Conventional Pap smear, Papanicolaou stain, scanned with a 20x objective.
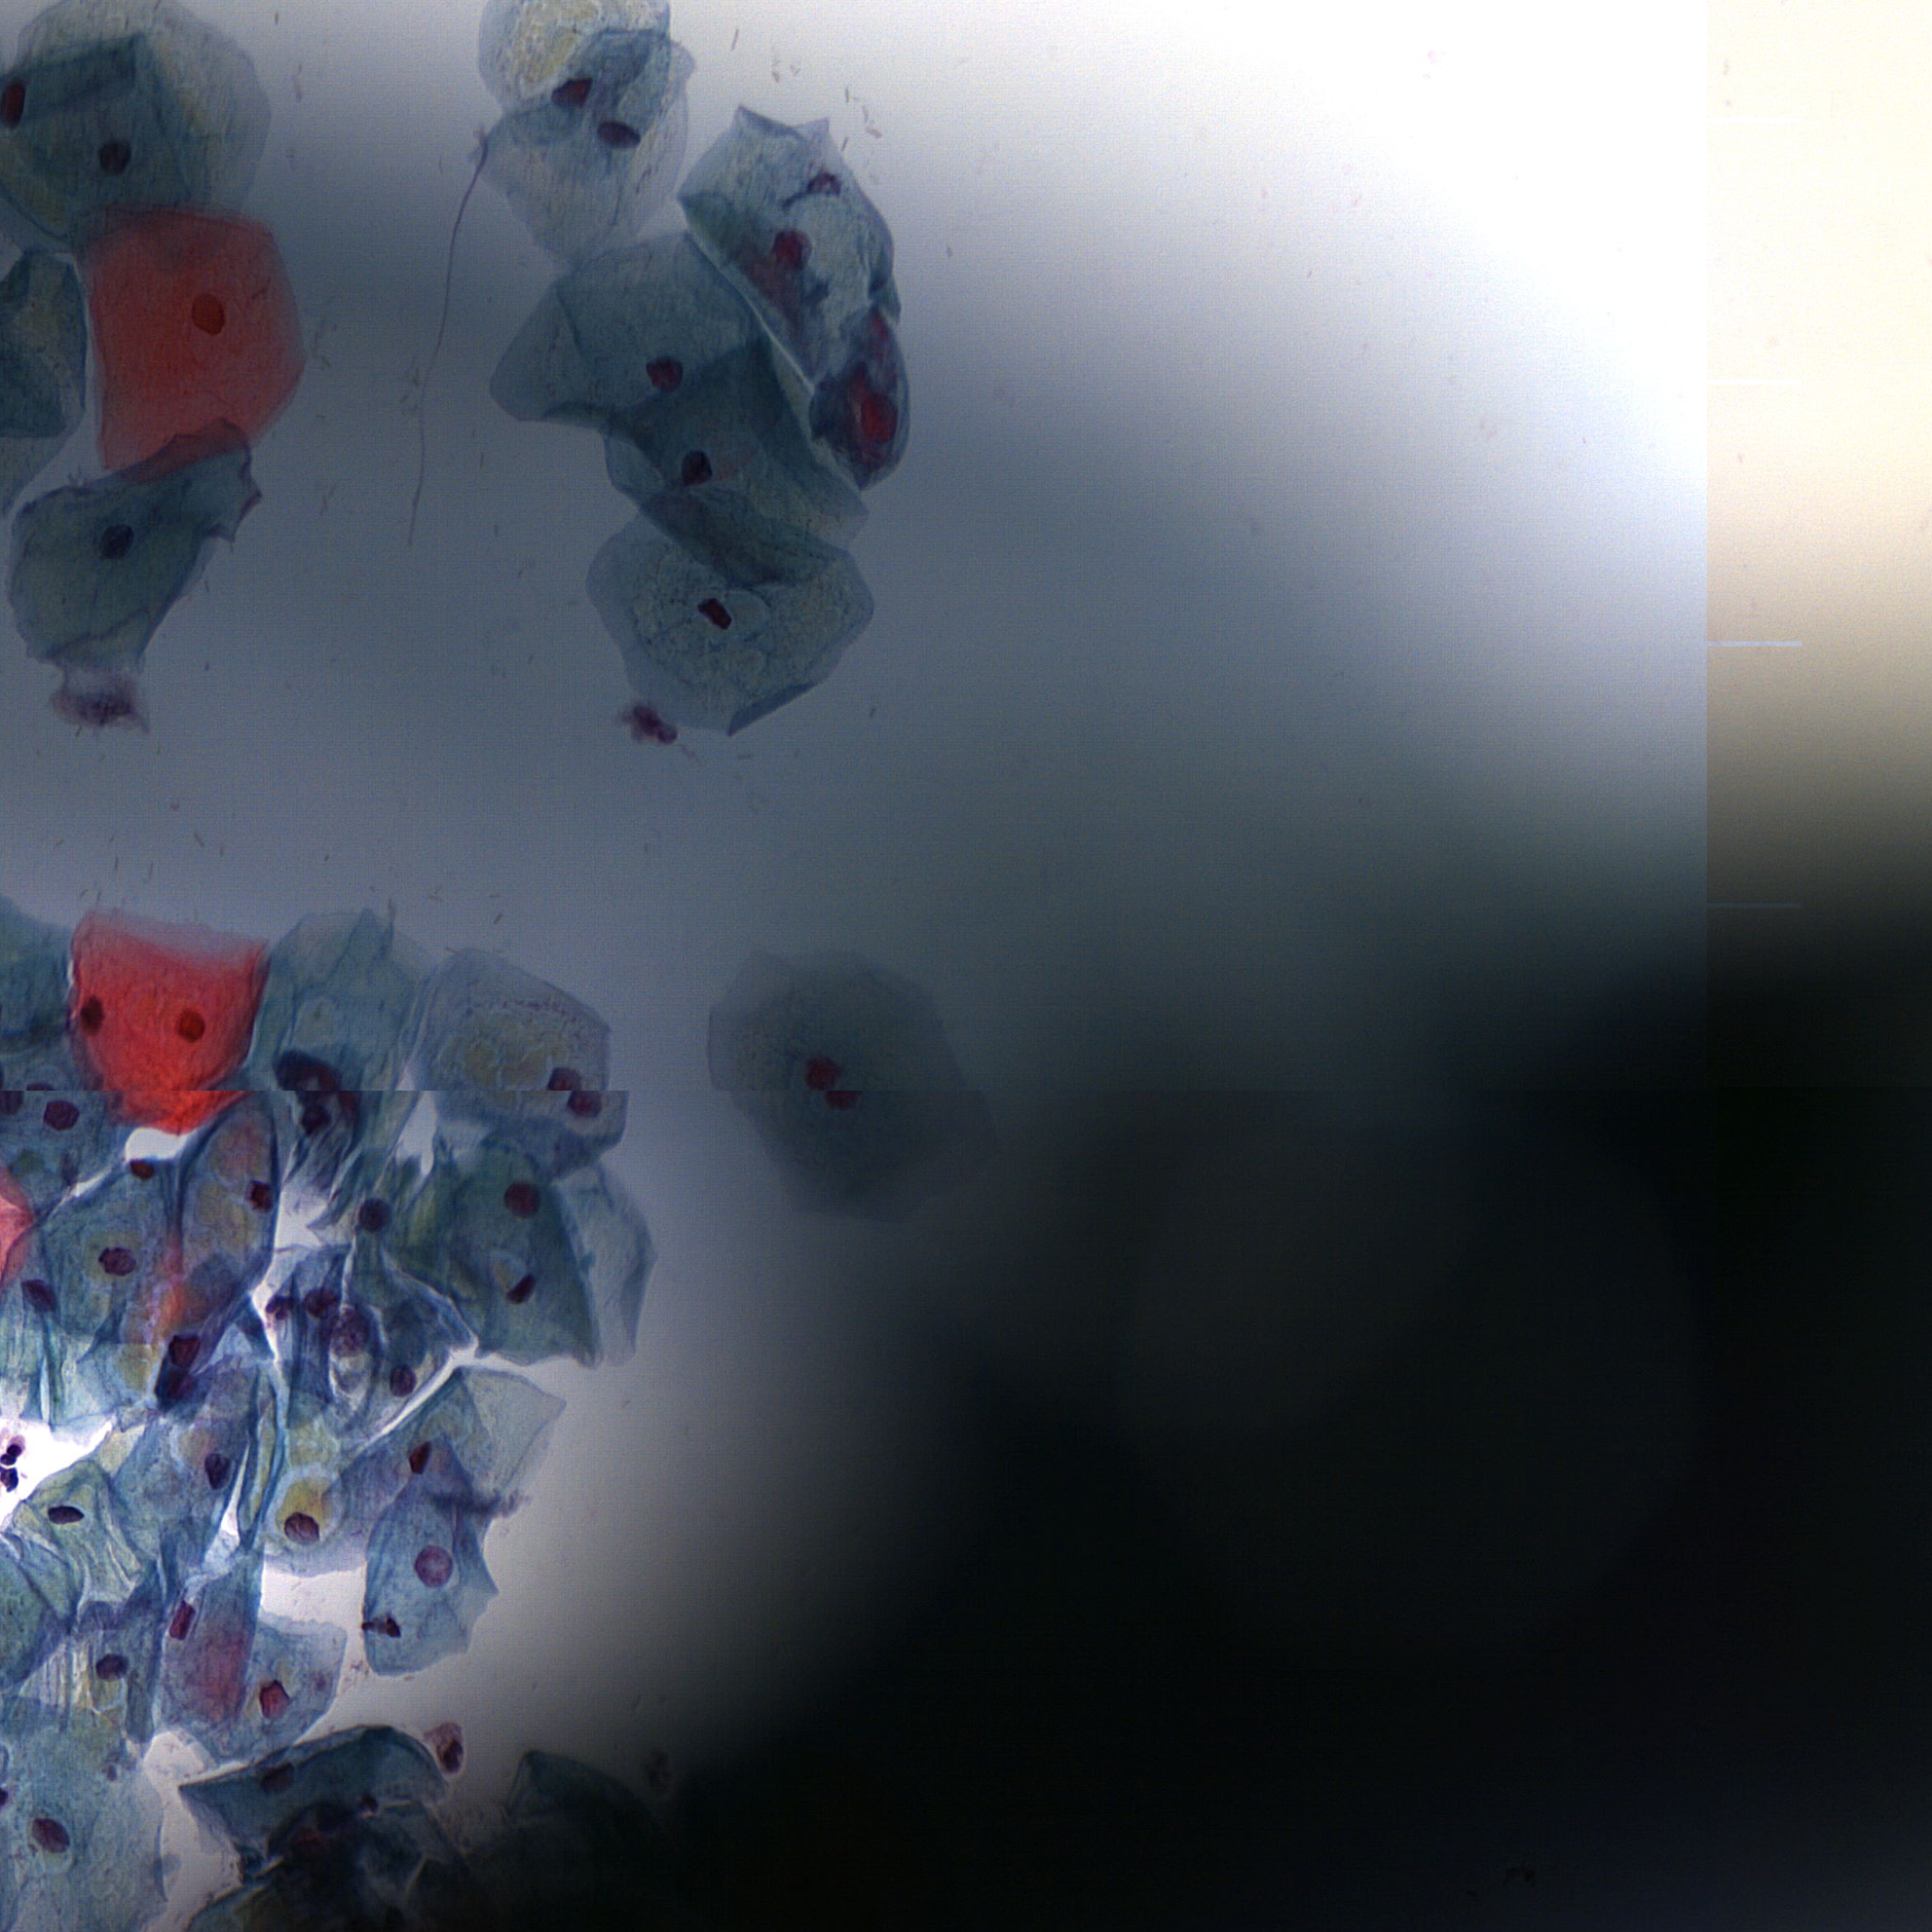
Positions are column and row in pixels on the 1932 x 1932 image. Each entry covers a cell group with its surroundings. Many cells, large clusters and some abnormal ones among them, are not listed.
No epithelial abnormality (NILM): column 631, row 56; column 120, row 120; column 788, row 193; column 233, row 297; column 118, row 1207; column 66, row 1316